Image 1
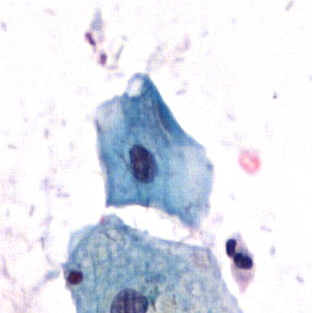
Cervical cytology (conventional smear), Papanicolaou stain.
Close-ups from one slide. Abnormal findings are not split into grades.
Screening result: no epithelial abnormality (NILM)
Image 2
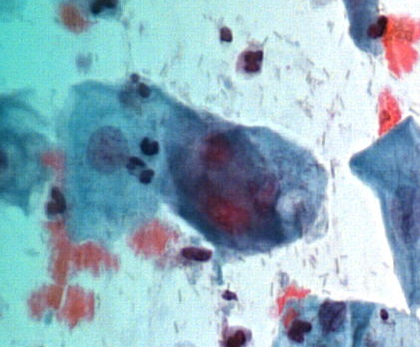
Screening result: no epithelial abnormality (NILM)
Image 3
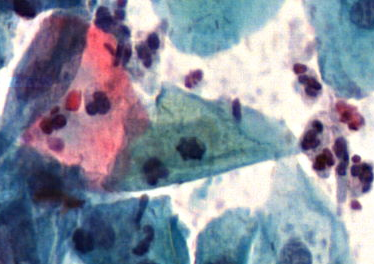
Screening result: no epithelial abnormality (NILM)